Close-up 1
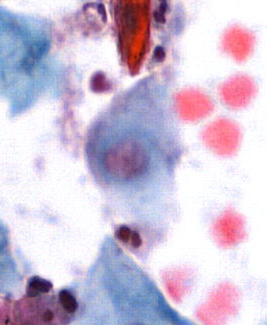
Digitized Pap smear, conventional preparation.
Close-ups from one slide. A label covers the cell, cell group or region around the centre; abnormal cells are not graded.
Seen here: normal, NILM.
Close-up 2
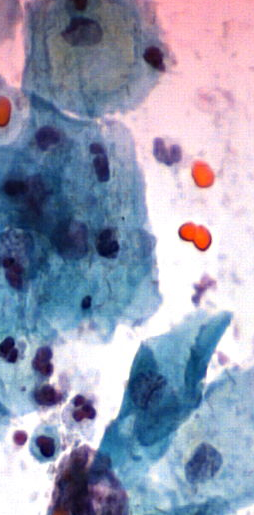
Seen here: normal, NILM.